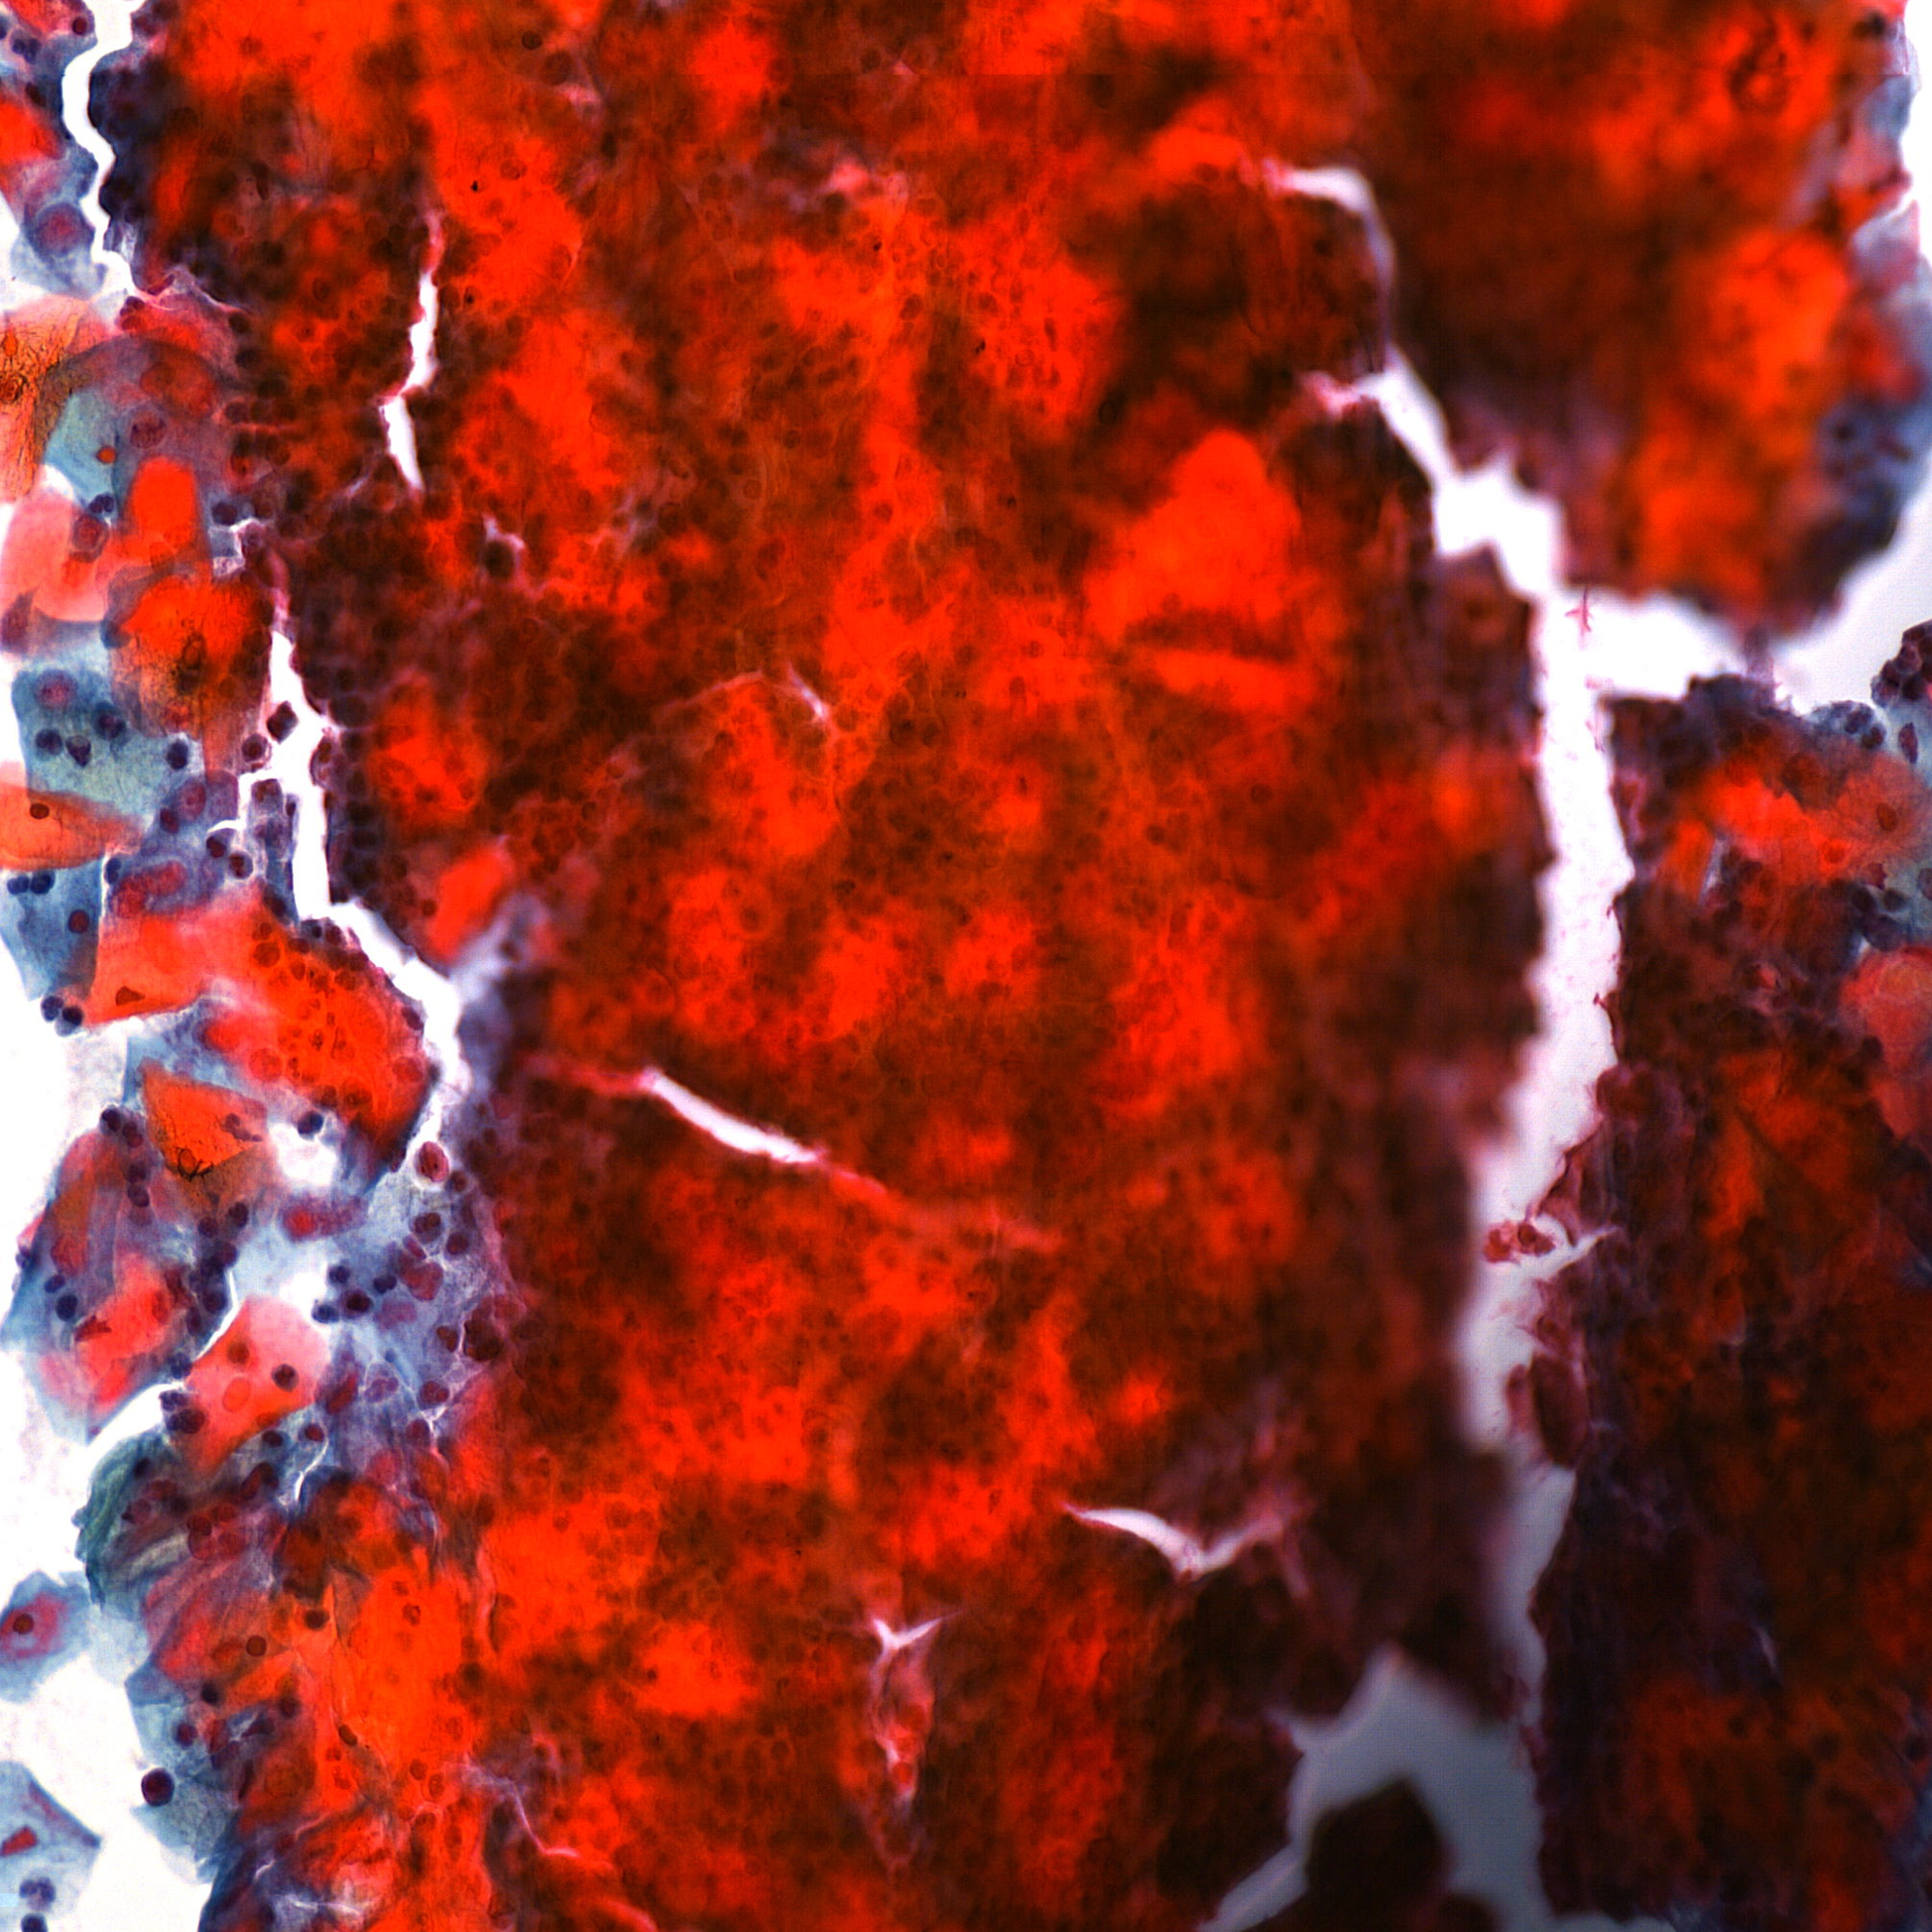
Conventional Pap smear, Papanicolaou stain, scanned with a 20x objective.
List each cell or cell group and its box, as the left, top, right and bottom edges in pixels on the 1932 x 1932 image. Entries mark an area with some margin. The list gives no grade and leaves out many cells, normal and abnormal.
1. No epithelial abnormality (NILM): left=73, top=1211, right=420, bottom=1564